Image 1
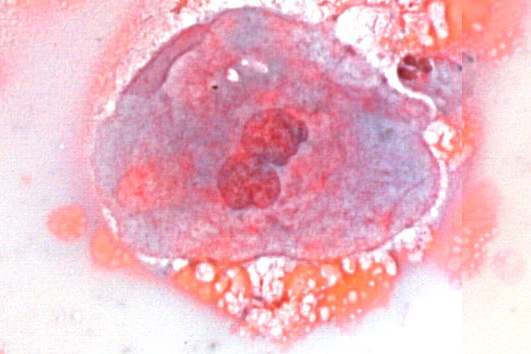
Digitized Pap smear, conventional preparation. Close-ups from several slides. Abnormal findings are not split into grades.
Screening result: abnormal epithelial cells
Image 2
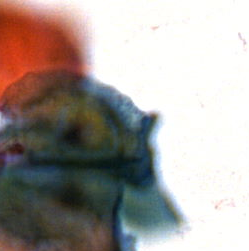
Screening result: not suitable for evaluation
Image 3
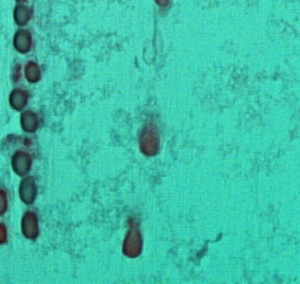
Screening result: not suitable for evaluation
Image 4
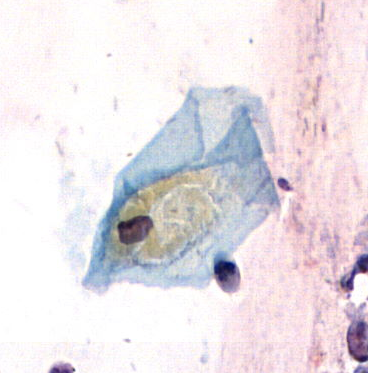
Screening result: no epithelial abnormality (NILM)
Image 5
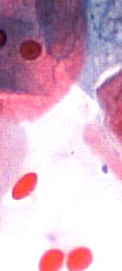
Screening result: no epithelial abnormality (NILM)